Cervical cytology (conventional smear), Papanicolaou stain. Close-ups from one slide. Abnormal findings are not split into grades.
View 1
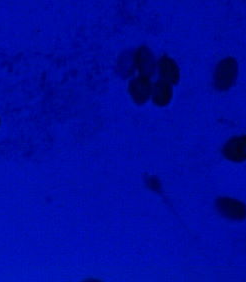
Classified as not suitable for evaluation.
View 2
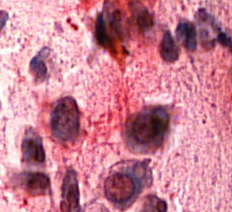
Interpretation: not suitable for evaluation.
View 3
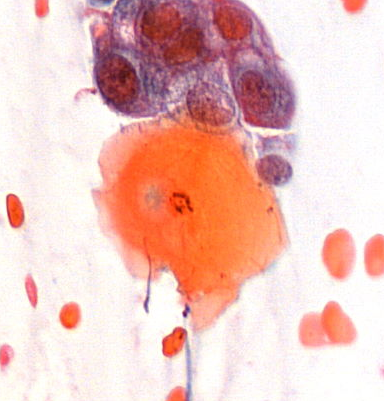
Interpretation: epithelial cell abnormality.
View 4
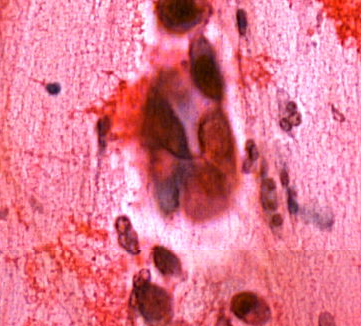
Interpretation: not suitable for evaluation.
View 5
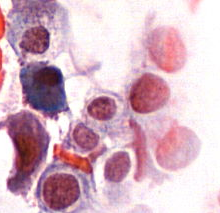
Epithelial cell abnormality.